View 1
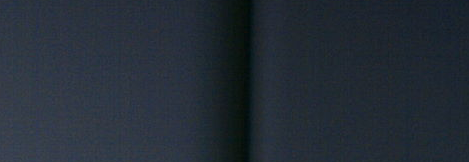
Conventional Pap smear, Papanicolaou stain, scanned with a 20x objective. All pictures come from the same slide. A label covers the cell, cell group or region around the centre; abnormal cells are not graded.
Seen here: not suitable for evaluation.
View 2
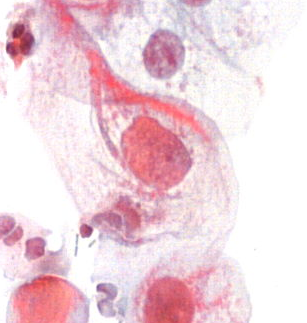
Read as abnormal cells (epithelial cell abnormality).
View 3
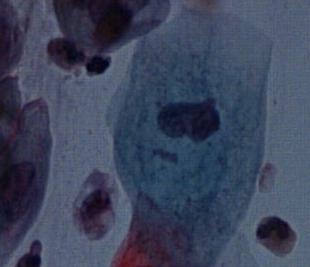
Abnormal cells (epithelial cell abnormality).